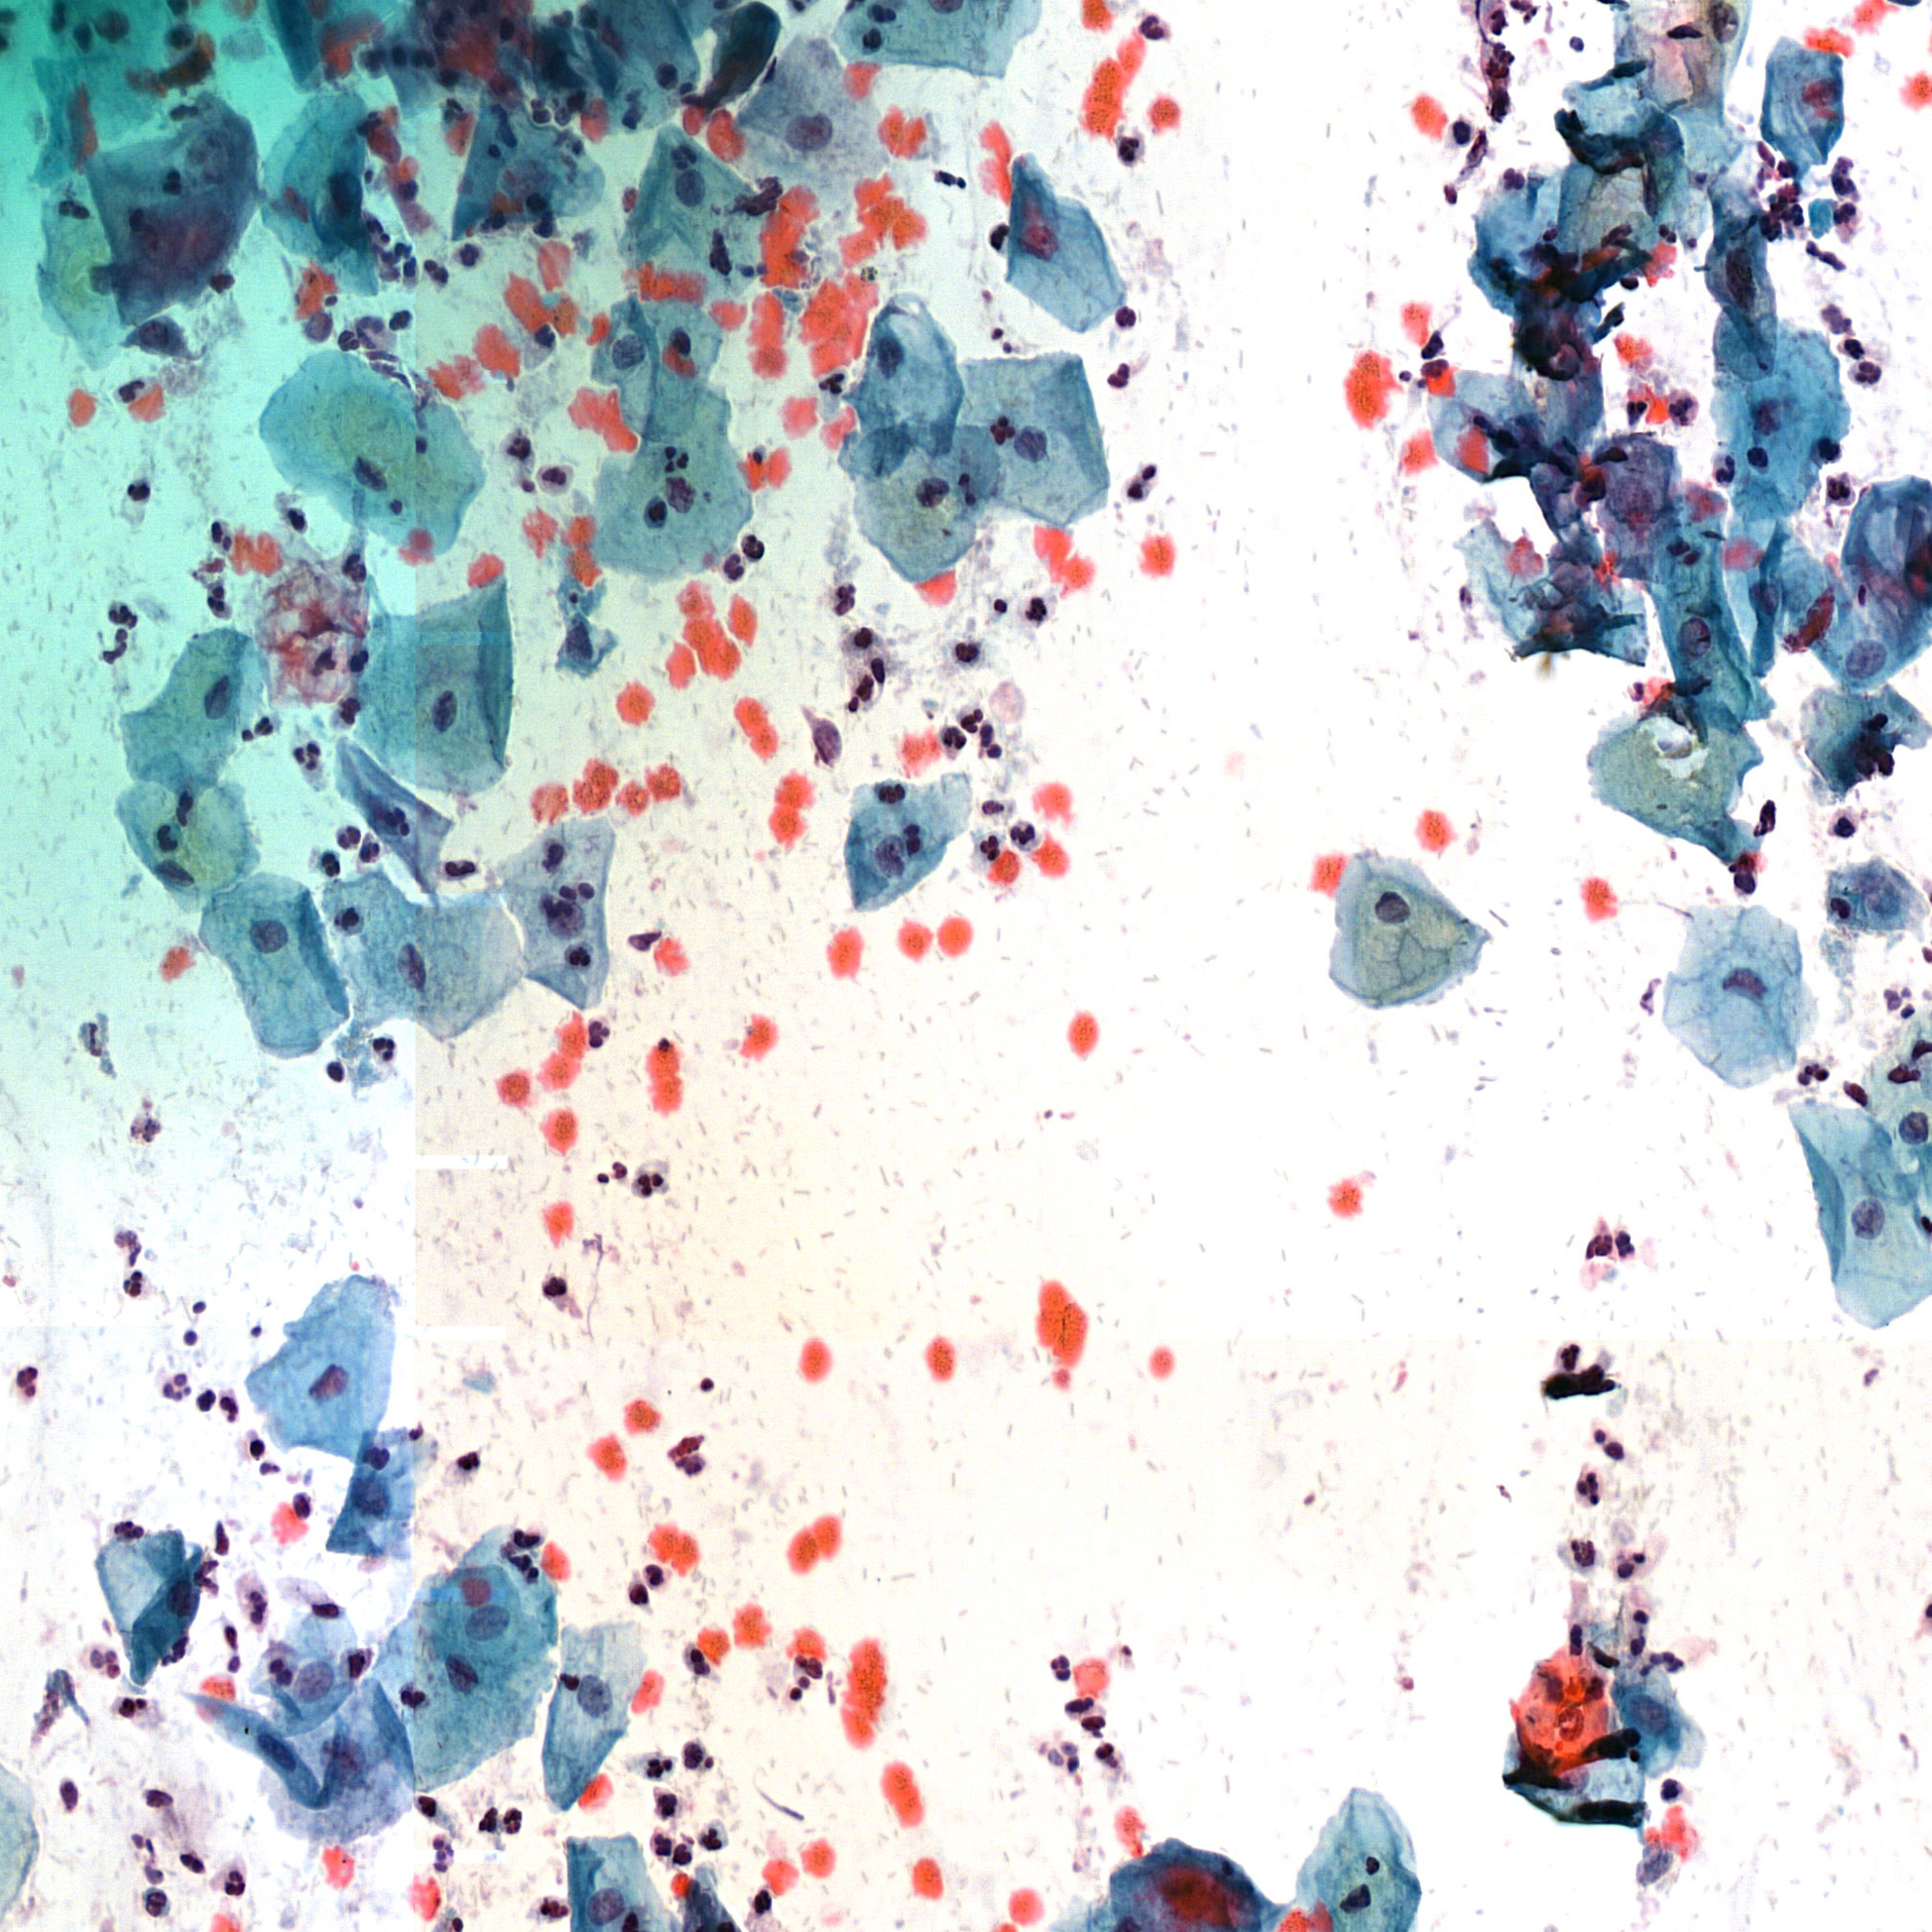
Digitized Pap smear, conventional preparation.
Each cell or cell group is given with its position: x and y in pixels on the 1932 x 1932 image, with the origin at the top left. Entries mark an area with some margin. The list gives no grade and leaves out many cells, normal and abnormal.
Abnormal epithelial cells: x=1604, y=214
Normal cells (NILM): x=1843, y=89; x=1062, y=248; x=979, y=448; x=374, y=455; x=433, y=691; x=1678, y=745; x=906, y=843; x=1406, y=929; x=1740, y=993; x=1869, y=1207; x=325, y=1364; x=137, y=1601; x=400, y=1689
Not suitable for evaluation: x=1171, y=1894